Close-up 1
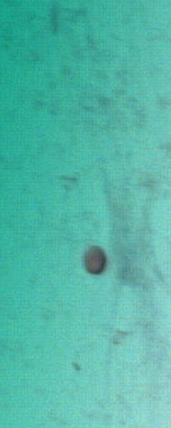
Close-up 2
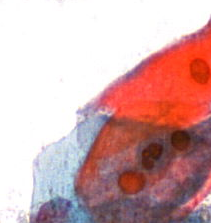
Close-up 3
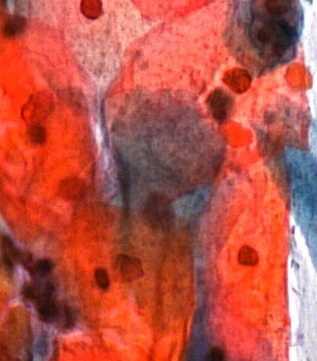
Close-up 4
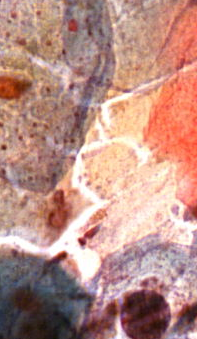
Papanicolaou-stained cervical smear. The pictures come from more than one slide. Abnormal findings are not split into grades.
Close-up 1: unsuitable for assessment
Close-up 2: negative for intraepithelial lesion or malignancy (NILM)
Close-up 3: negative for intraepithelial lesion or malignancy (NILM)
Close-up 4: epithelial cell abnormality